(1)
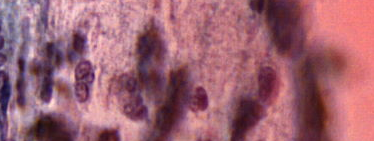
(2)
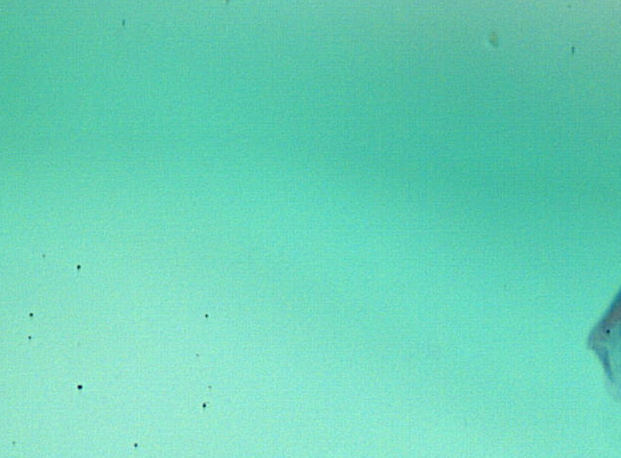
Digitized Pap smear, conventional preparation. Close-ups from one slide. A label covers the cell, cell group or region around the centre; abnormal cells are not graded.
Image 1: not interpretable
Image 2: not interpretable